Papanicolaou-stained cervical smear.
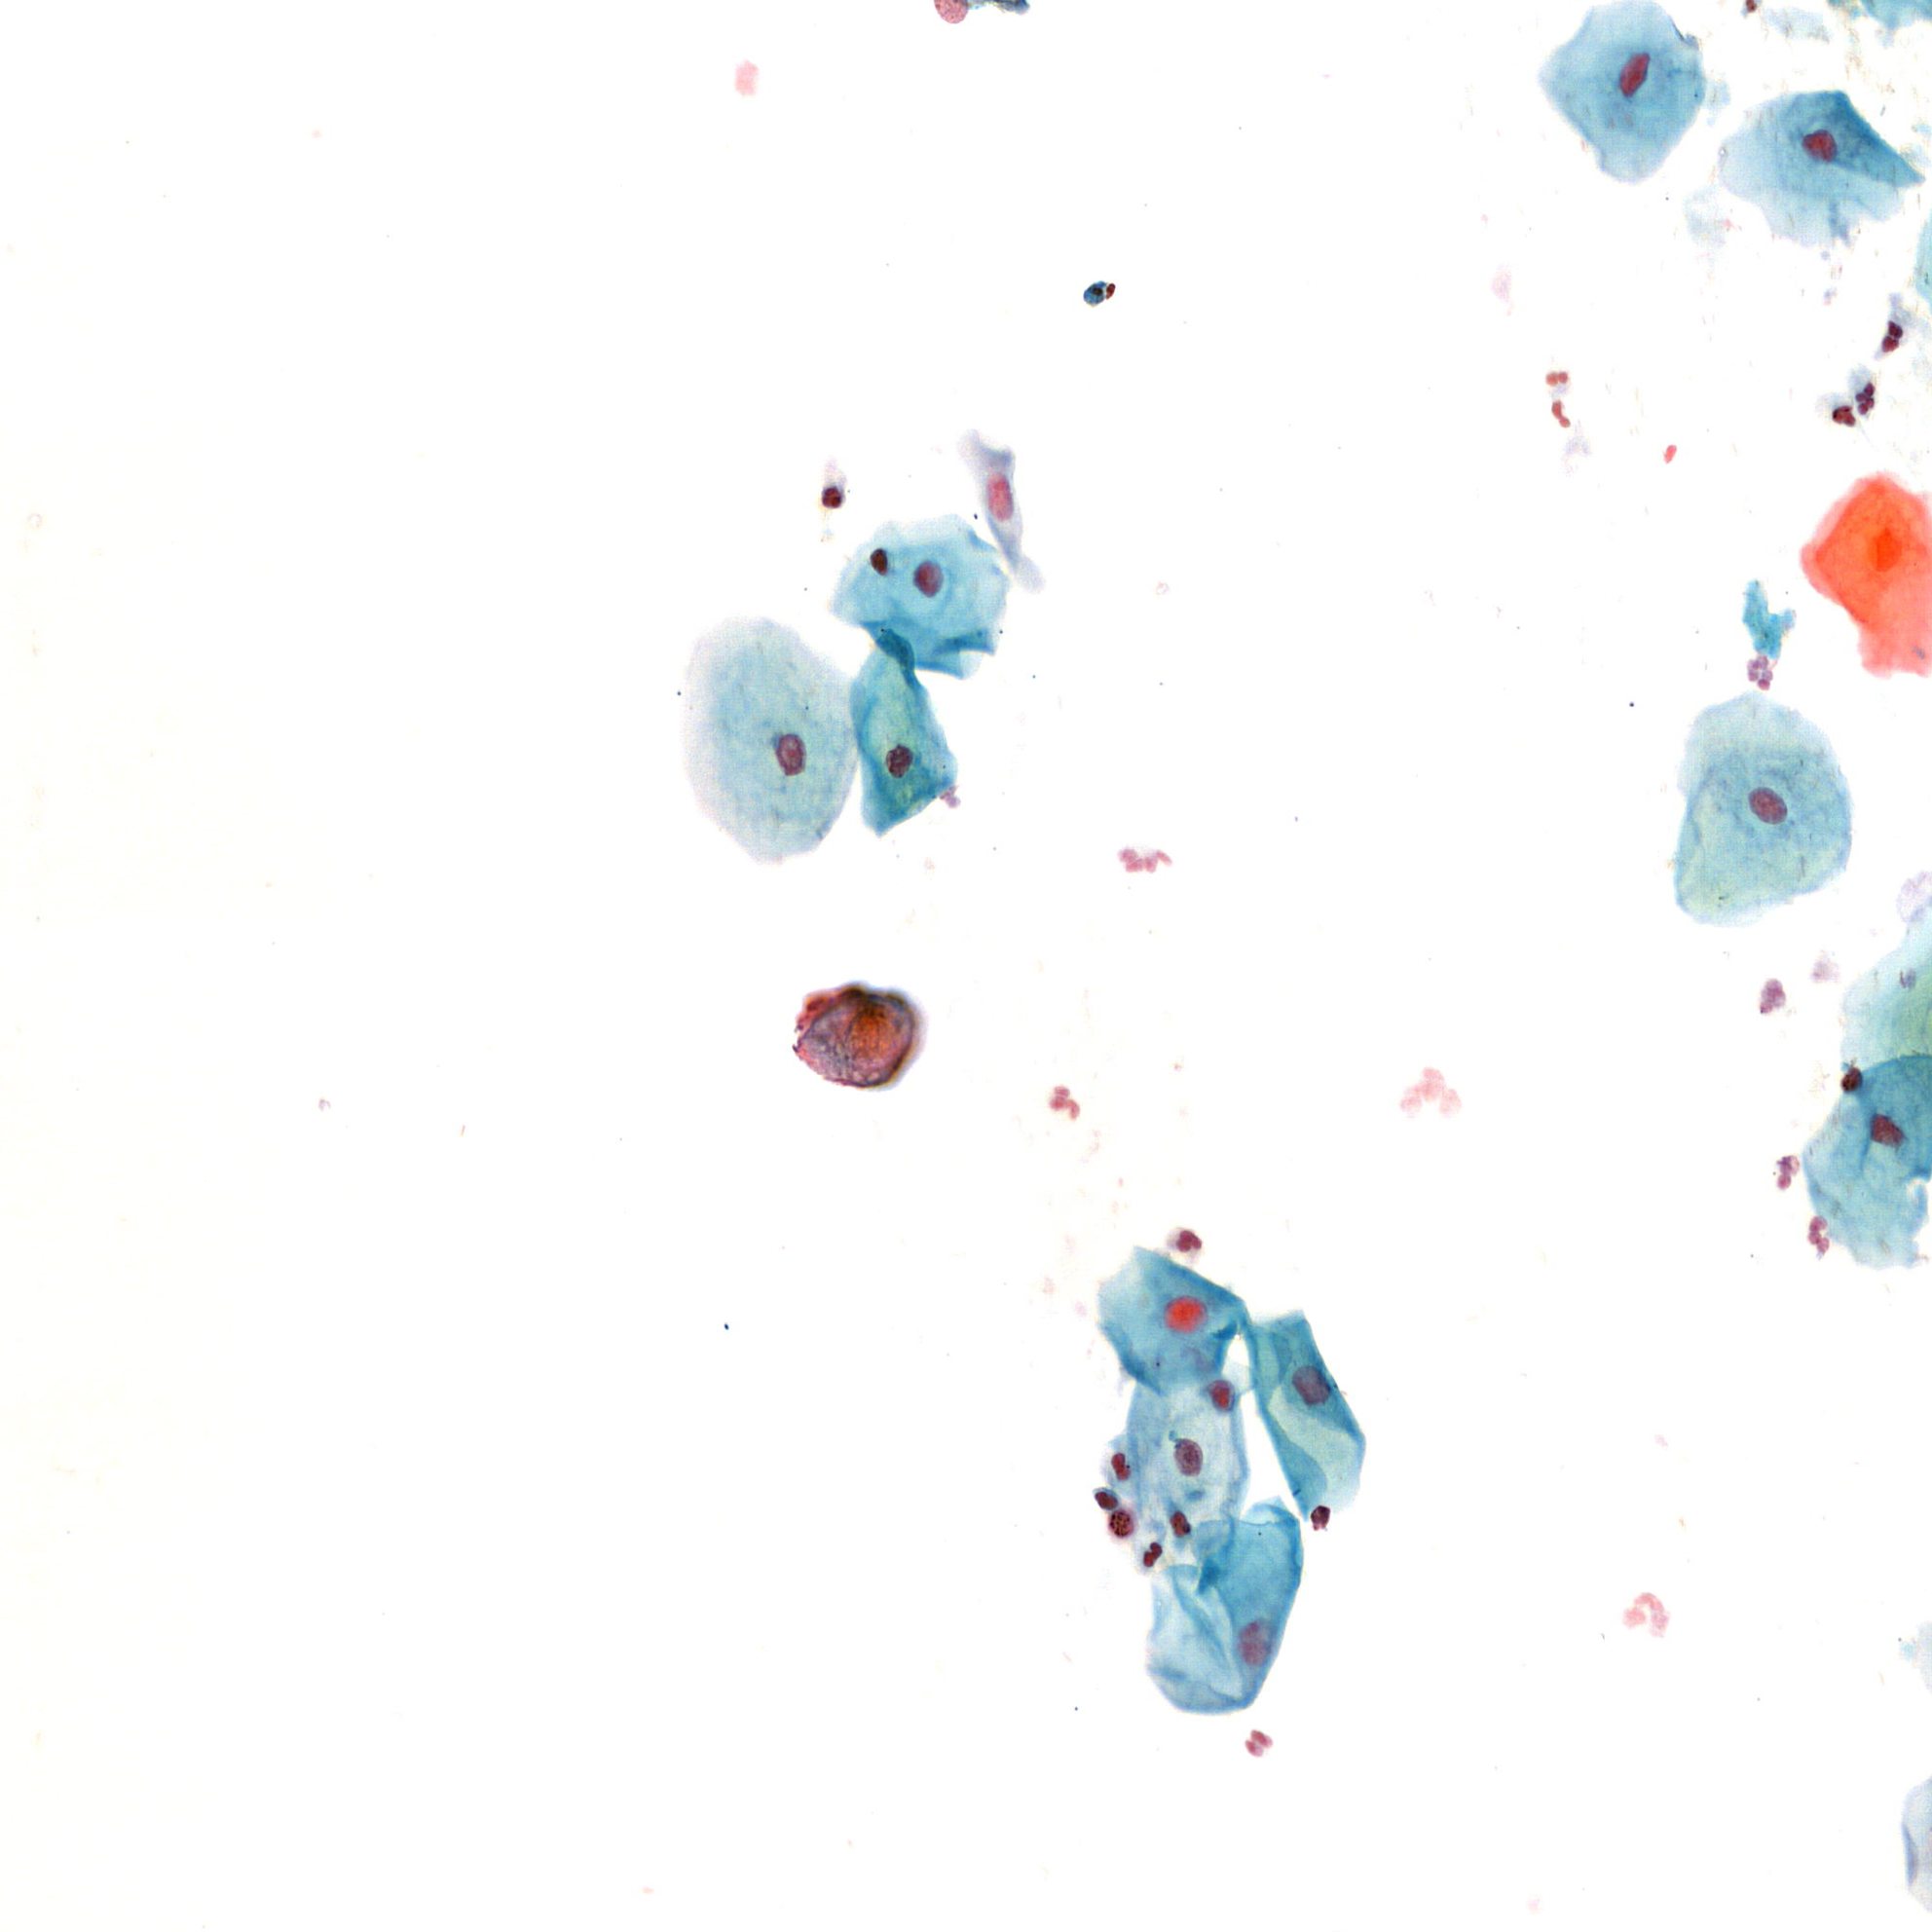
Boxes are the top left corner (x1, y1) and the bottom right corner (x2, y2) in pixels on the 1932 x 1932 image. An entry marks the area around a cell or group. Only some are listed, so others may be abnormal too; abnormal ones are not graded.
- x1=1714, y1=850, x2=1932, y2=1368: no epithelial abnormality (NILM)